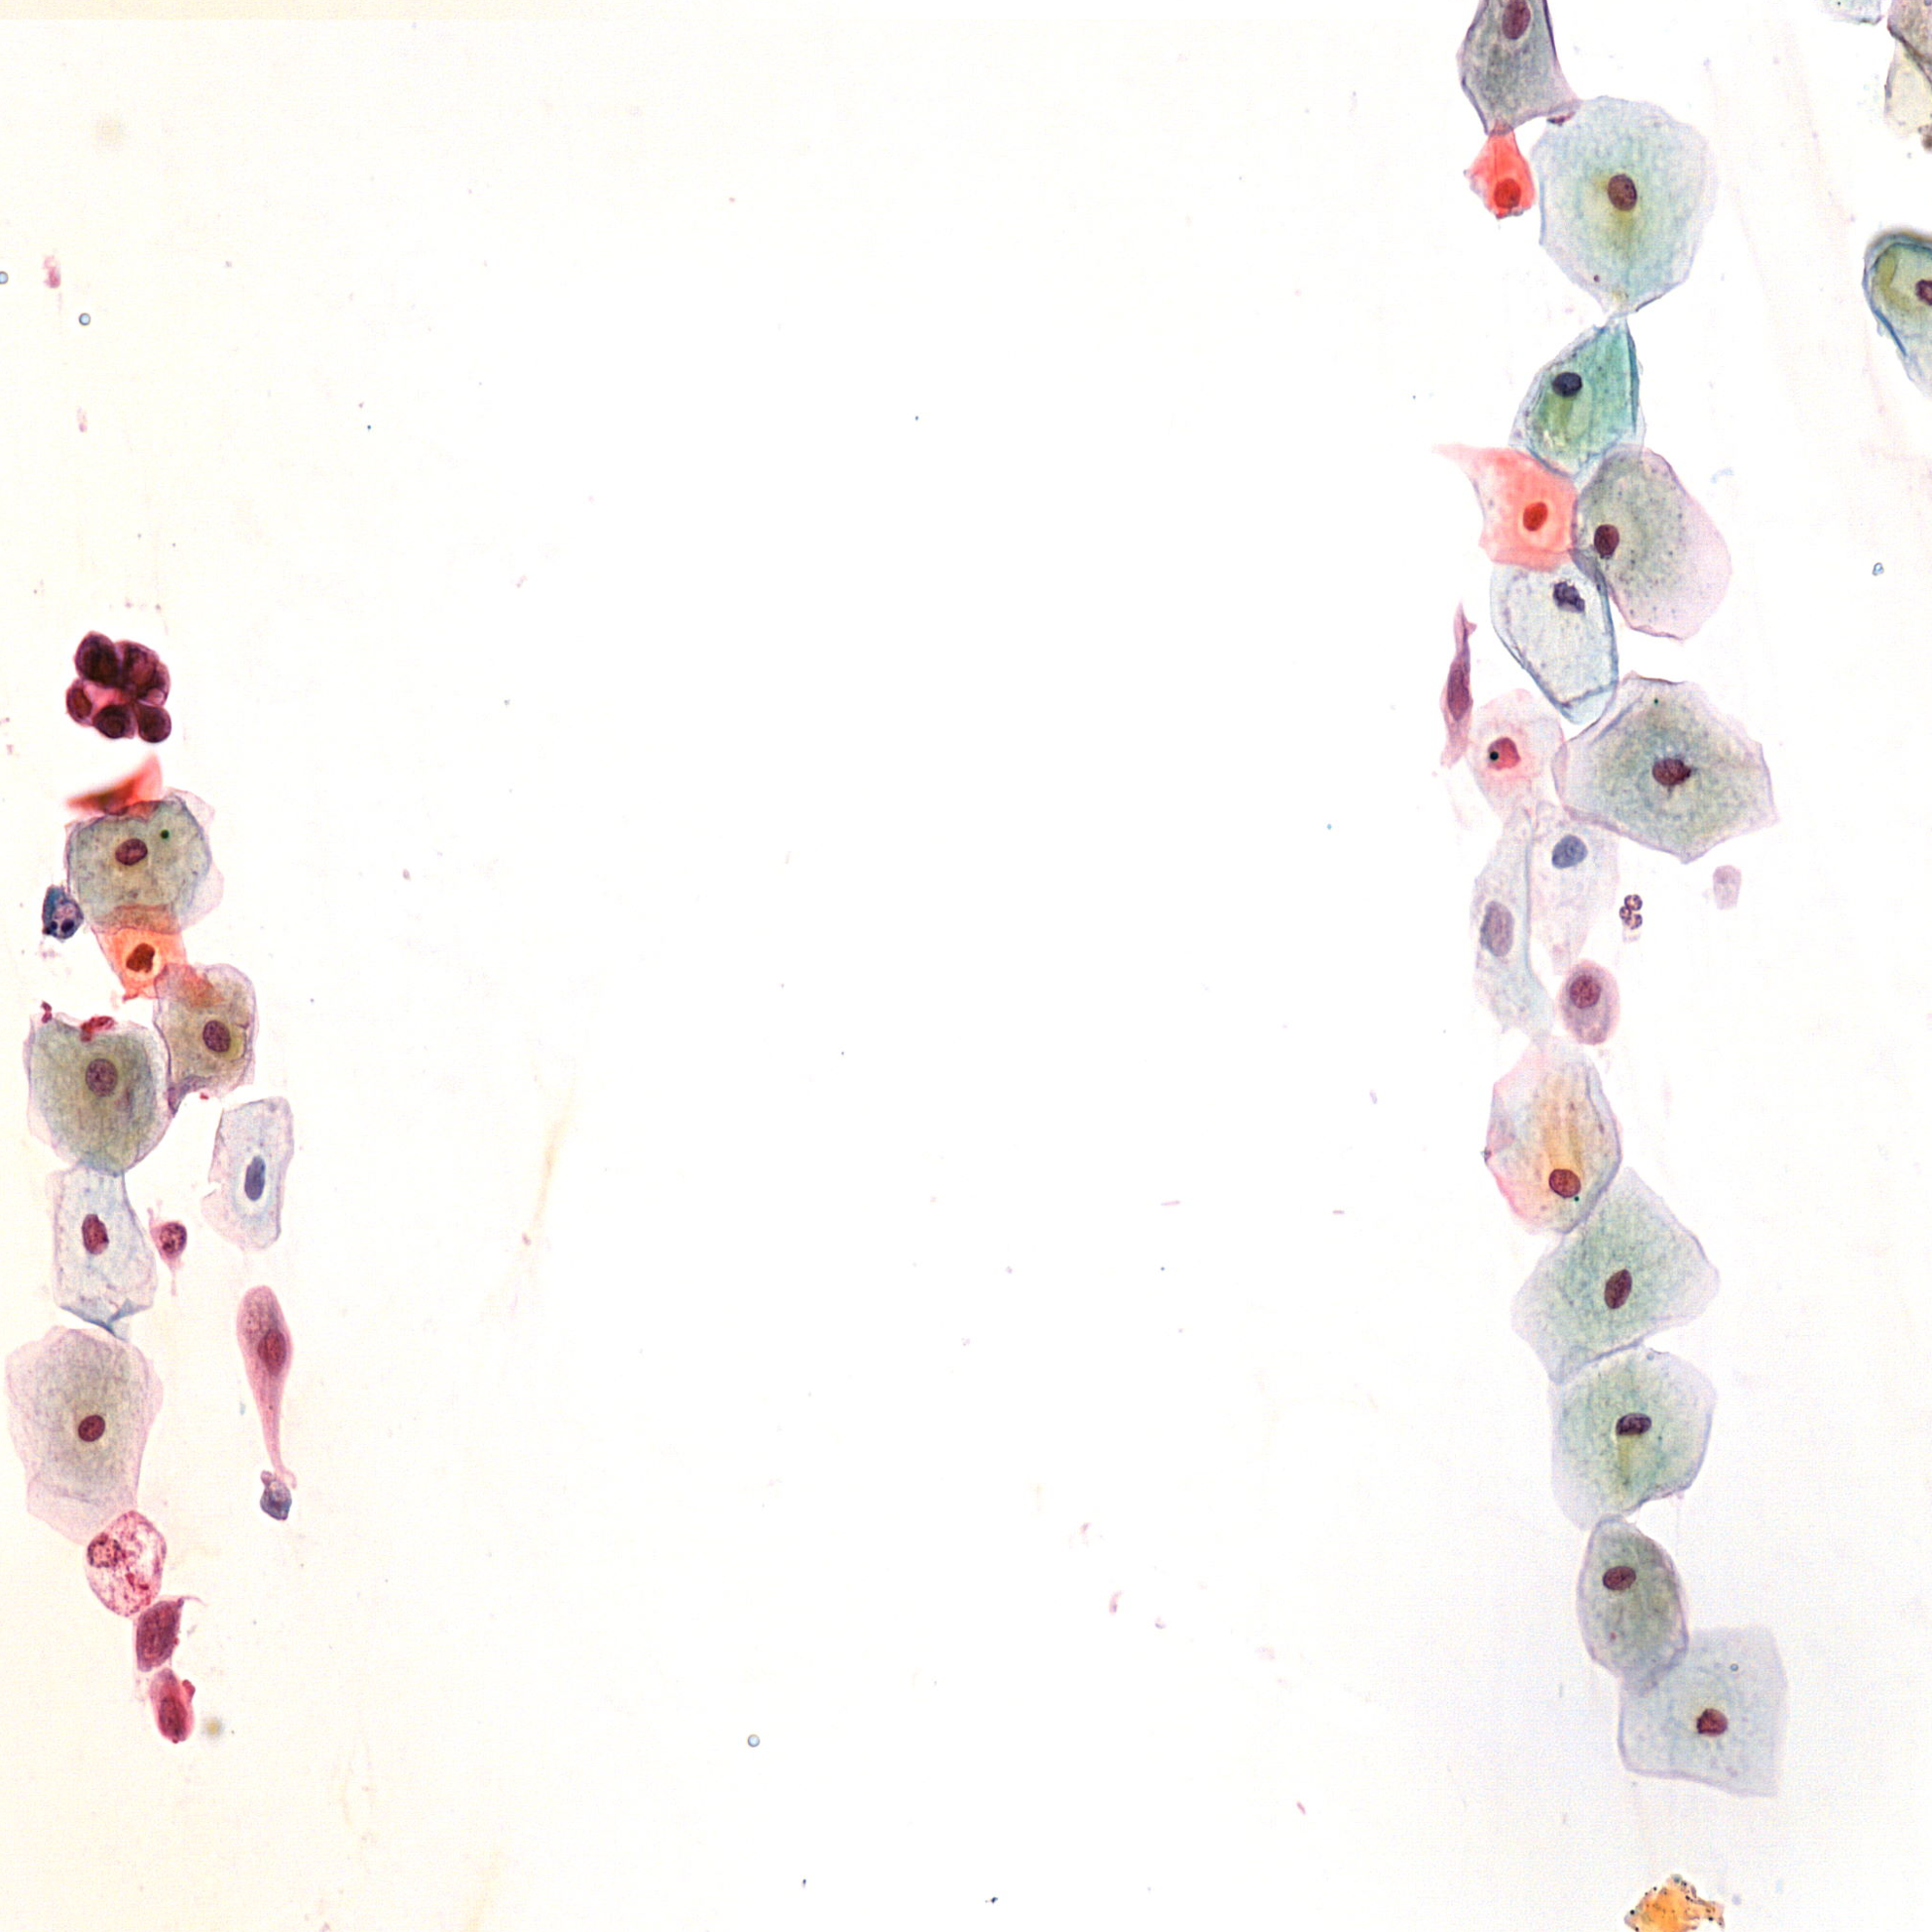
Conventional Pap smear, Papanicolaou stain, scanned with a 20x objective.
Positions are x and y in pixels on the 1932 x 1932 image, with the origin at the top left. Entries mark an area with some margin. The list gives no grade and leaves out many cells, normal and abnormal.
Epithelial cell abnormality: x=100, y=686
No epithelial abnormality (NILM): x=96, y=1085; x=1551, y=1146